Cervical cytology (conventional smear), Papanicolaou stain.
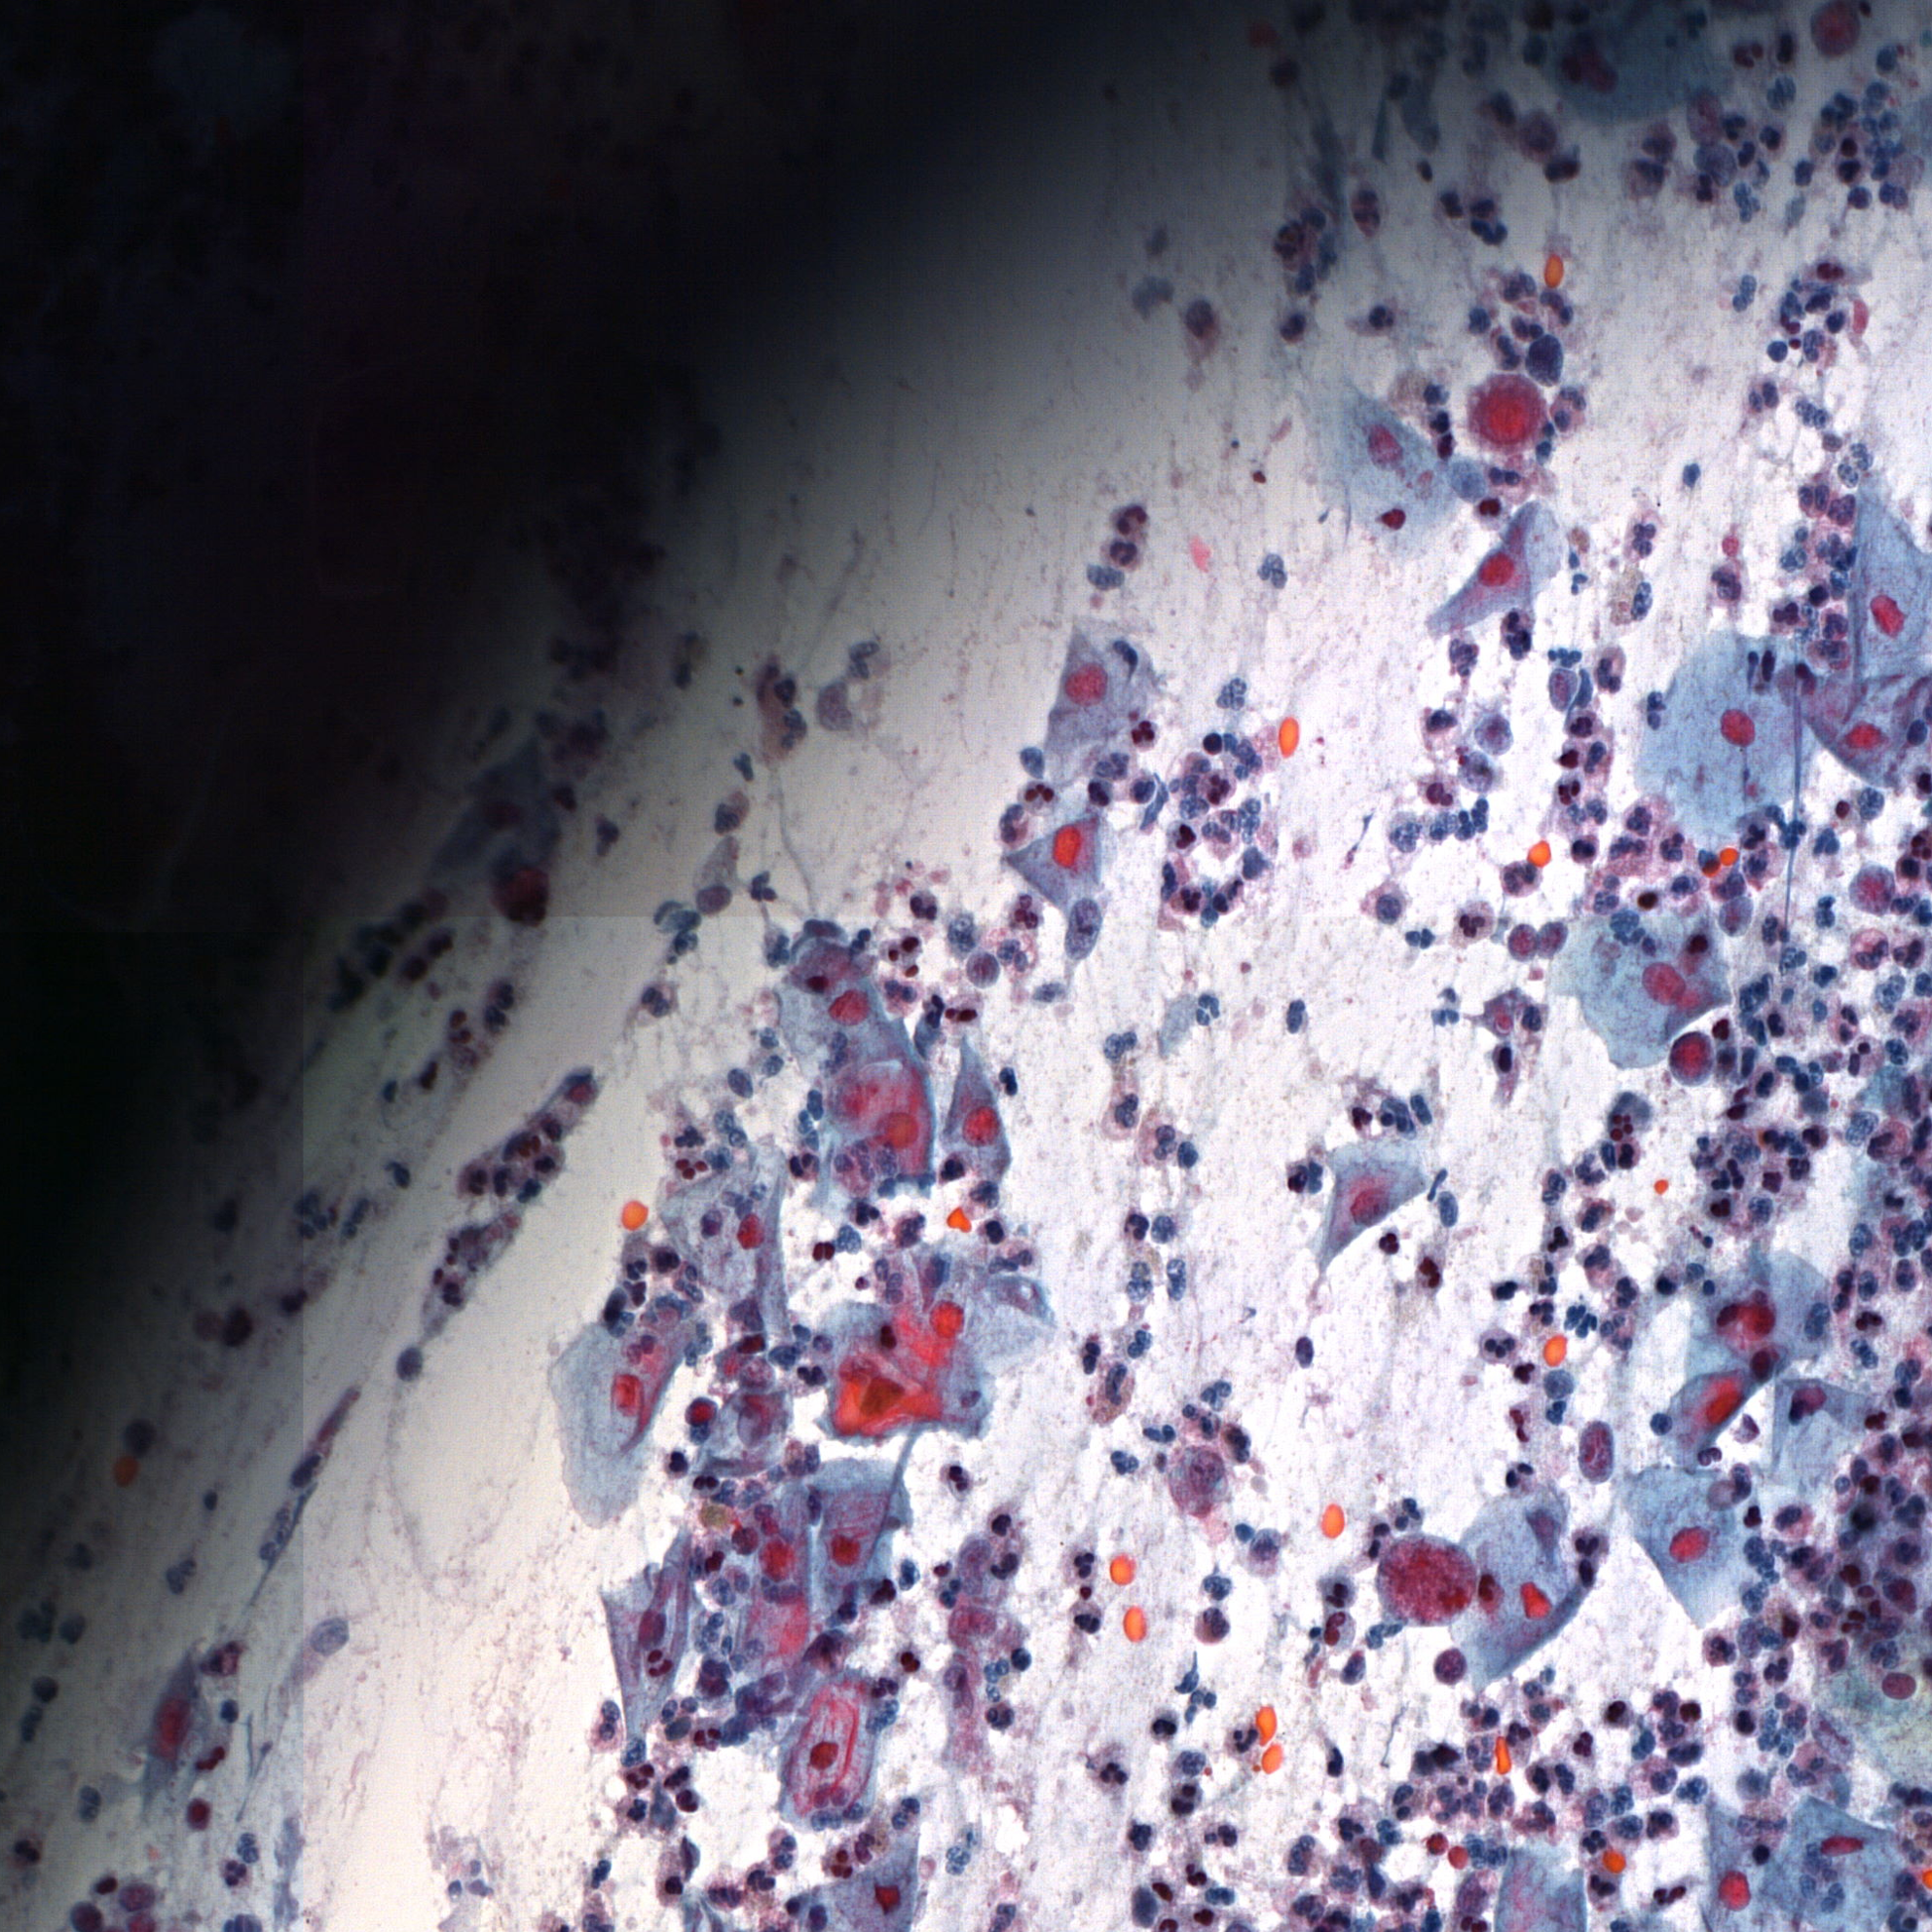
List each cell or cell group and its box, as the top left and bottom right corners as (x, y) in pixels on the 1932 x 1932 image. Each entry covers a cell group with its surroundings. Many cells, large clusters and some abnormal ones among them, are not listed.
1. Epithelial cell abnormality: (725, 1163), (1133, 1534)
2. Not suitable for evaluation: (1372, 1741), (1678, 1932)